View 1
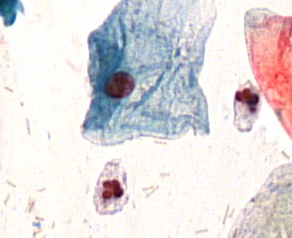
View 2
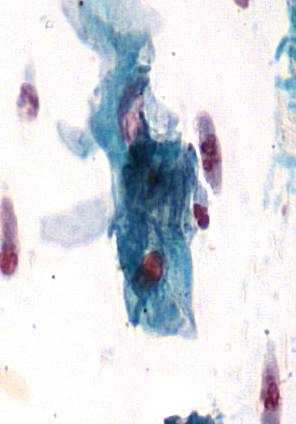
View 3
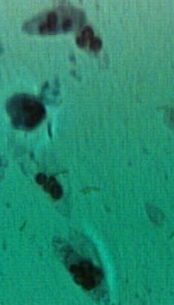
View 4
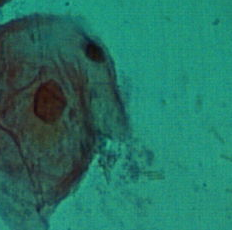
Cervical cytology (conventional smear), Papanicolaou stain.
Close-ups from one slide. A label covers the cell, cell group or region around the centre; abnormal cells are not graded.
View 1: normal, NILM
View 2: normal, NILM
View 3: not suitable for evaluation
View 4: normal, NILM